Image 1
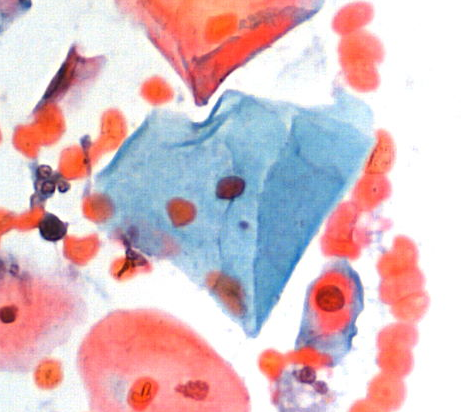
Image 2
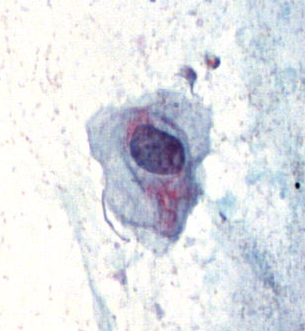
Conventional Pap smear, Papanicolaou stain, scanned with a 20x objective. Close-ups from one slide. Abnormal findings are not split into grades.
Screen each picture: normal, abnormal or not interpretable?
Image 1: no epithelial abnormality (NILM)
Image 2: abnormal cells (epithelial cell abnormality)